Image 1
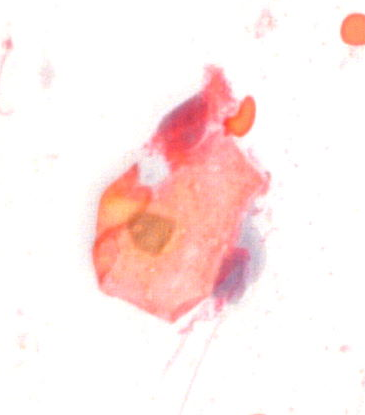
Conventional Pap smear, Papanicolaou stain, scanned with a 20x objective.
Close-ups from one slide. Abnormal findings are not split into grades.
Screening result: abnormal cells (epithelial cell abnormality)
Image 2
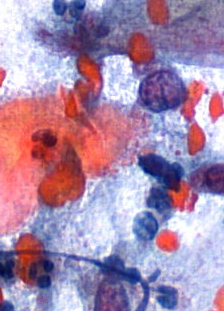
Screening result: abnormal cells (epithelial cell abnormality)
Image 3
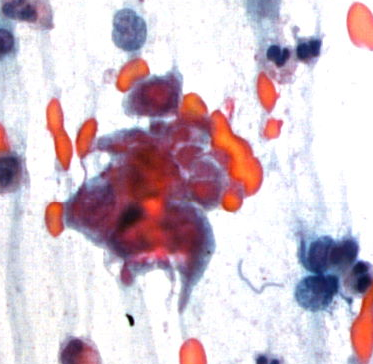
Screening result: abnormal cells (epithelial cell abnormality)
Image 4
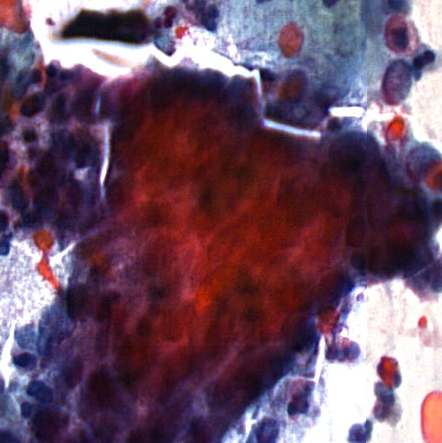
Screening result: abnormal cells (epithelial cell abnormality)